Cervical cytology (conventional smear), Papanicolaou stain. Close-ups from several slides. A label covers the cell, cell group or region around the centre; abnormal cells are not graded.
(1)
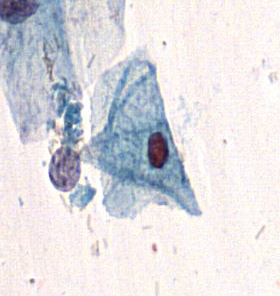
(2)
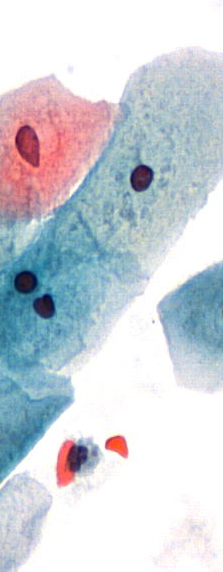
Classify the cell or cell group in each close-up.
Image 1: no epithelial abnormality (NILM)
Image 2: no epithelial abnormality (NILM)